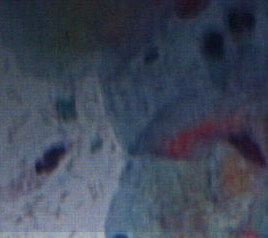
Papanicolaou-stained cervical smear.
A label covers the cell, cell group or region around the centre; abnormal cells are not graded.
{"screening_result": "not interpretable"}